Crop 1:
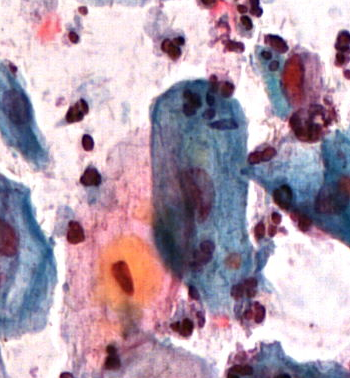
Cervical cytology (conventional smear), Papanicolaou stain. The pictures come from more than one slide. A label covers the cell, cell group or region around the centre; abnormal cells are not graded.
{"screening_result": "normal cells (NILM)"}
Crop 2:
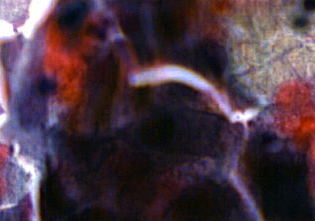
{"screening_result": "not interpretable"}
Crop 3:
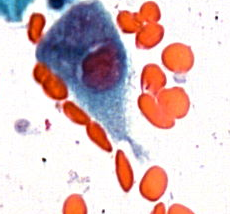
{"screening_result": "abnormal cells (epithelial cell abnormality)"}
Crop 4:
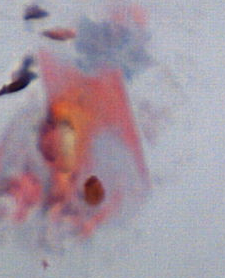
{"screening_result": "not interpretable"}
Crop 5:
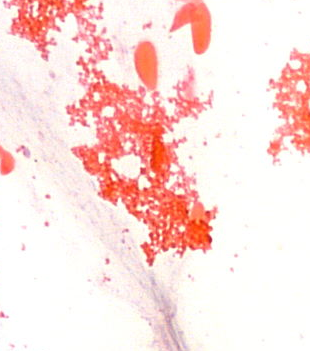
{"screening_result": "not interpretable"}
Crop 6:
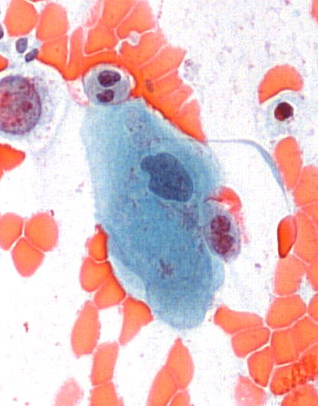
{"screening_result": "abnormal cells (epithelial cell abnormality)"}
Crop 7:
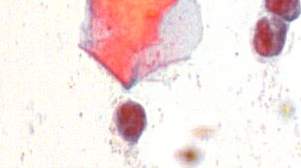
{"screening_result": "not interpretable"}
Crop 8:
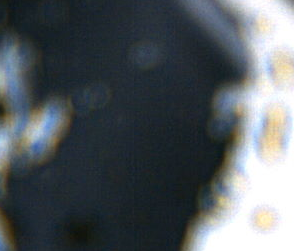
{"screening_result": "not interpretable"}